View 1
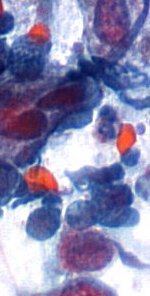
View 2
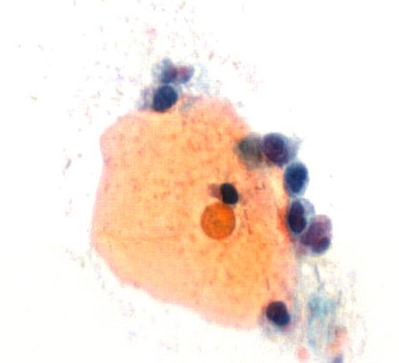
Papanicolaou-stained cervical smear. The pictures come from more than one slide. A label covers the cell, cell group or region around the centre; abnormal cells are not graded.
View 1: abnormal epithelial cells
View 2: negative for intraepithelial lesion or malignancy (NILM)